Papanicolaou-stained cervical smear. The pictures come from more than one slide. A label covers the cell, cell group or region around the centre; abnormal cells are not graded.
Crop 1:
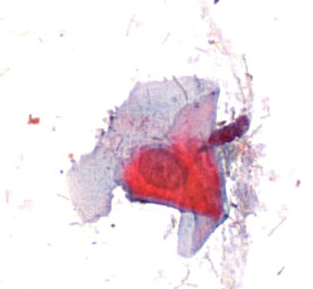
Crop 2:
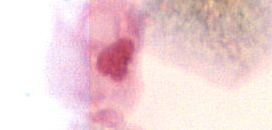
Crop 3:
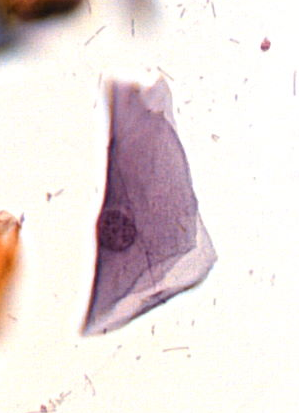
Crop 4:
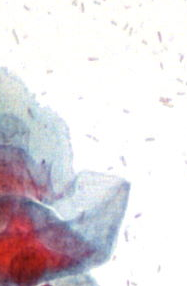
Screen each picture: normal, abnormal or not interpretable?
Crop 1: negative for intraepithelial lesion or malignancy (NILM)
Crop 2: negative for intraepithelial lesion or malignancy (NILM)
Crop 3: negative for intraepithelial lesion or malignancy (NILM)
Crop 4: not interpretable